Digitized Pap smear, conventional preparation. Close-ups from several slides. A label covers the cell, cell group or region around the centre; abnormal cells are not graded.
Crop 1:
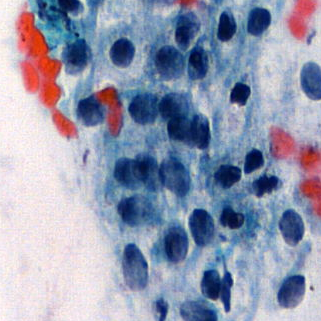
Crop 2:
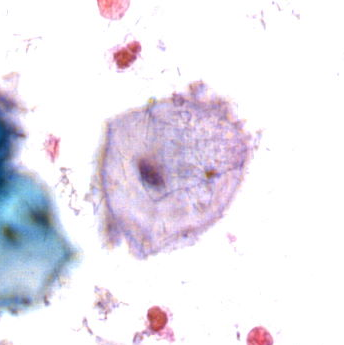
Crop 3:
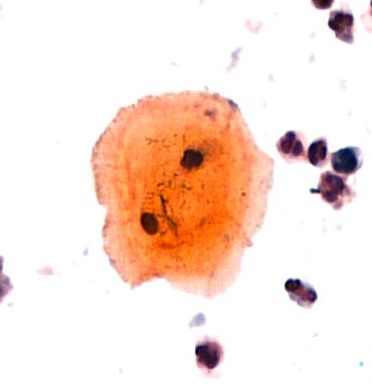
Crop 1: normal cells (NILM)
Crop 2: normal cells (NILM)
Crop 3: normal cells (NILM)